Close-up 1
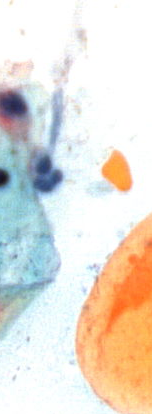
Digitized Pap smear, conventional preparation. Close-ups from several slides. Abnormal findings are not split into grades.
Read as not suitable for evaluation.
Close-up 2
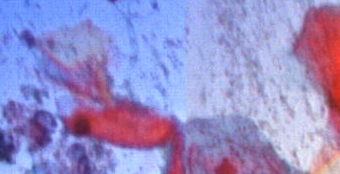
Not suitable for evaluation.
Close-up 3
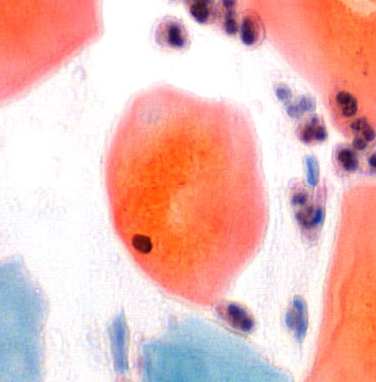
Seen here: no epithelial abnormality (NILM).
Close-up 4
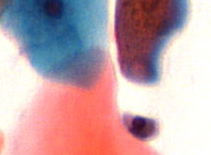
Classified as not suitable for evaluation.
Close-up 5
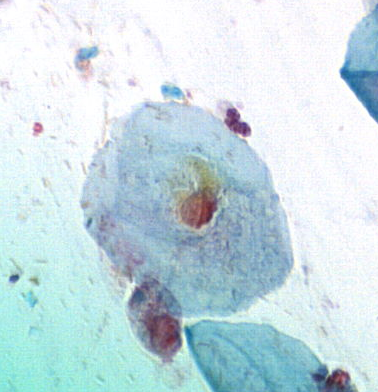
Interpretation: no epithelial abnormality (NILM).
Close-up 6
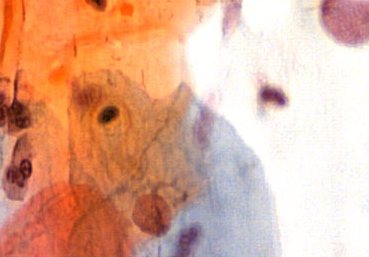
Seen here: no epithelial abnormality (NILM).